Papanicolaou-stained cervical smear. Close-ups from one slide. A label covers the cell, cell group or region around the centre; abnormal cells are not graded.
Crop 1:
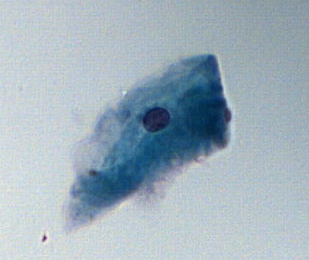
Classified as negative for intraepithelial lesion or malignancy (NILM).
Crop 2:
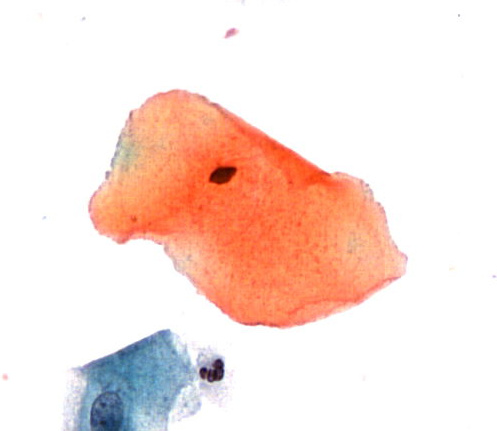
Interpretation: negative for intraepithelial lesion or malignancy (NILM).